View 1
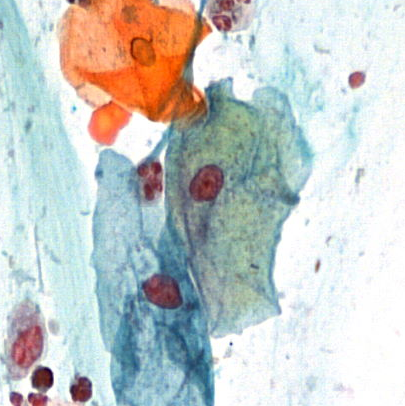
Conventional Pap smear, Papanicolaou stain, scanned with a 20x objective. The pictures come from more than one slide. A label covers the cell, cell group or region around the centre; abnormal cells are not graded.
Read as normal, NILM.
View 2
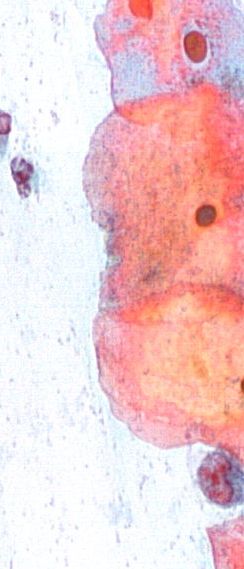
Read as unsuitable for assessment.
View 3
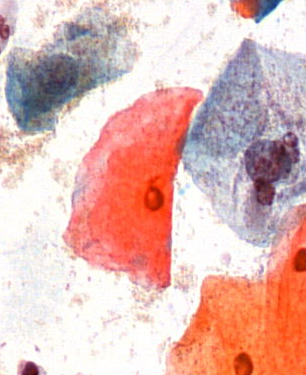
Seen here: abnormal epithelial cells.
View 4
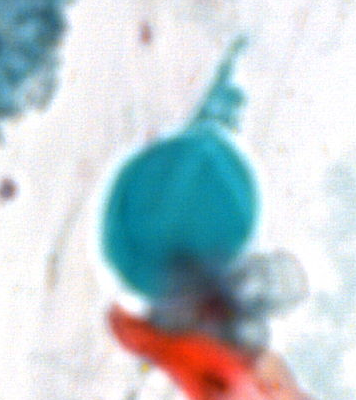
Seen here: unsuitable for assessment.
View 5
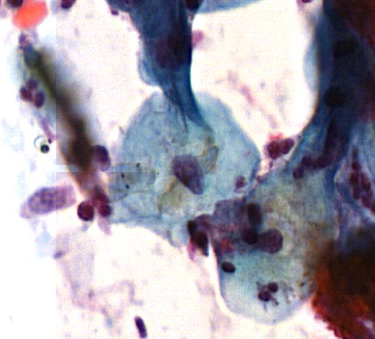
Interpretation: unsuitable for assessment.